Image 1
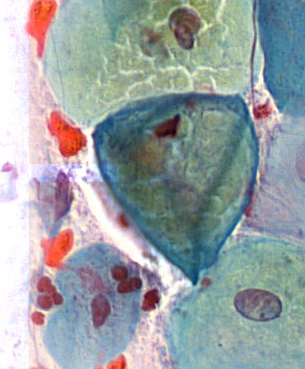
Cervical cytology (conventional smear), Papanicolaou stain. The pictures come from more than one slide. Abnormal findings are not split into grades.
Screening result: negative for intraepithelial lesion or malignancy (NILM)
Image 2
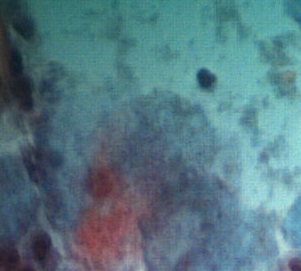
Screening result: unsuitable for assessment
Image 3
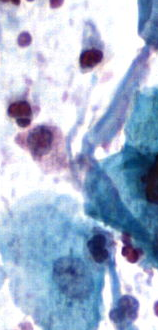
Screening result: negative for intraepithelial lesion or malignancy (NILM)
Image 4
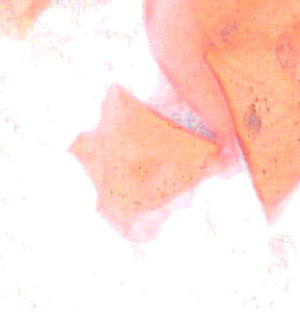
Screening result: unsuitable for assessment
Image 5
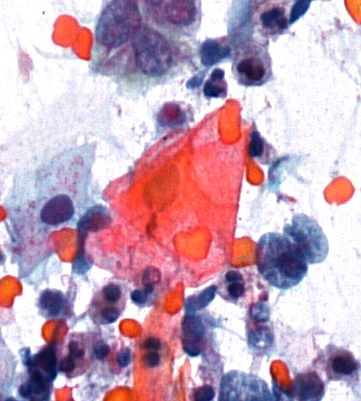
Screening result: epithelial cell abnormality
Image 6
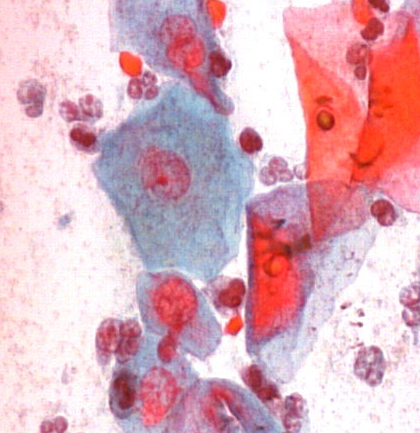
Screening result: epithelial cell abnormality